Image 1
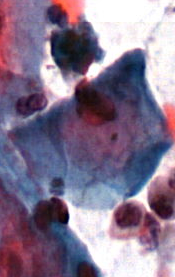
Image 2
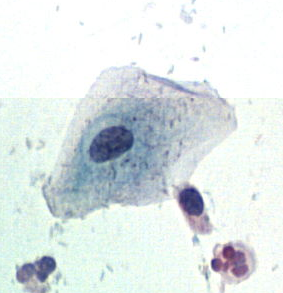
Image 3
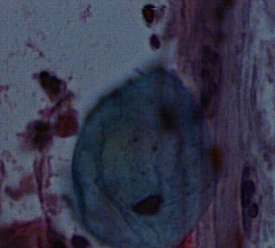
Papanicolaou-stained cervical smear.
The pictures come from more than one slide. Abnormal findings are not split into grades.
Image 1: unsuitable for assessment
Image 2: epithelial cell abnormality
Image 3: unsuitable for assessment